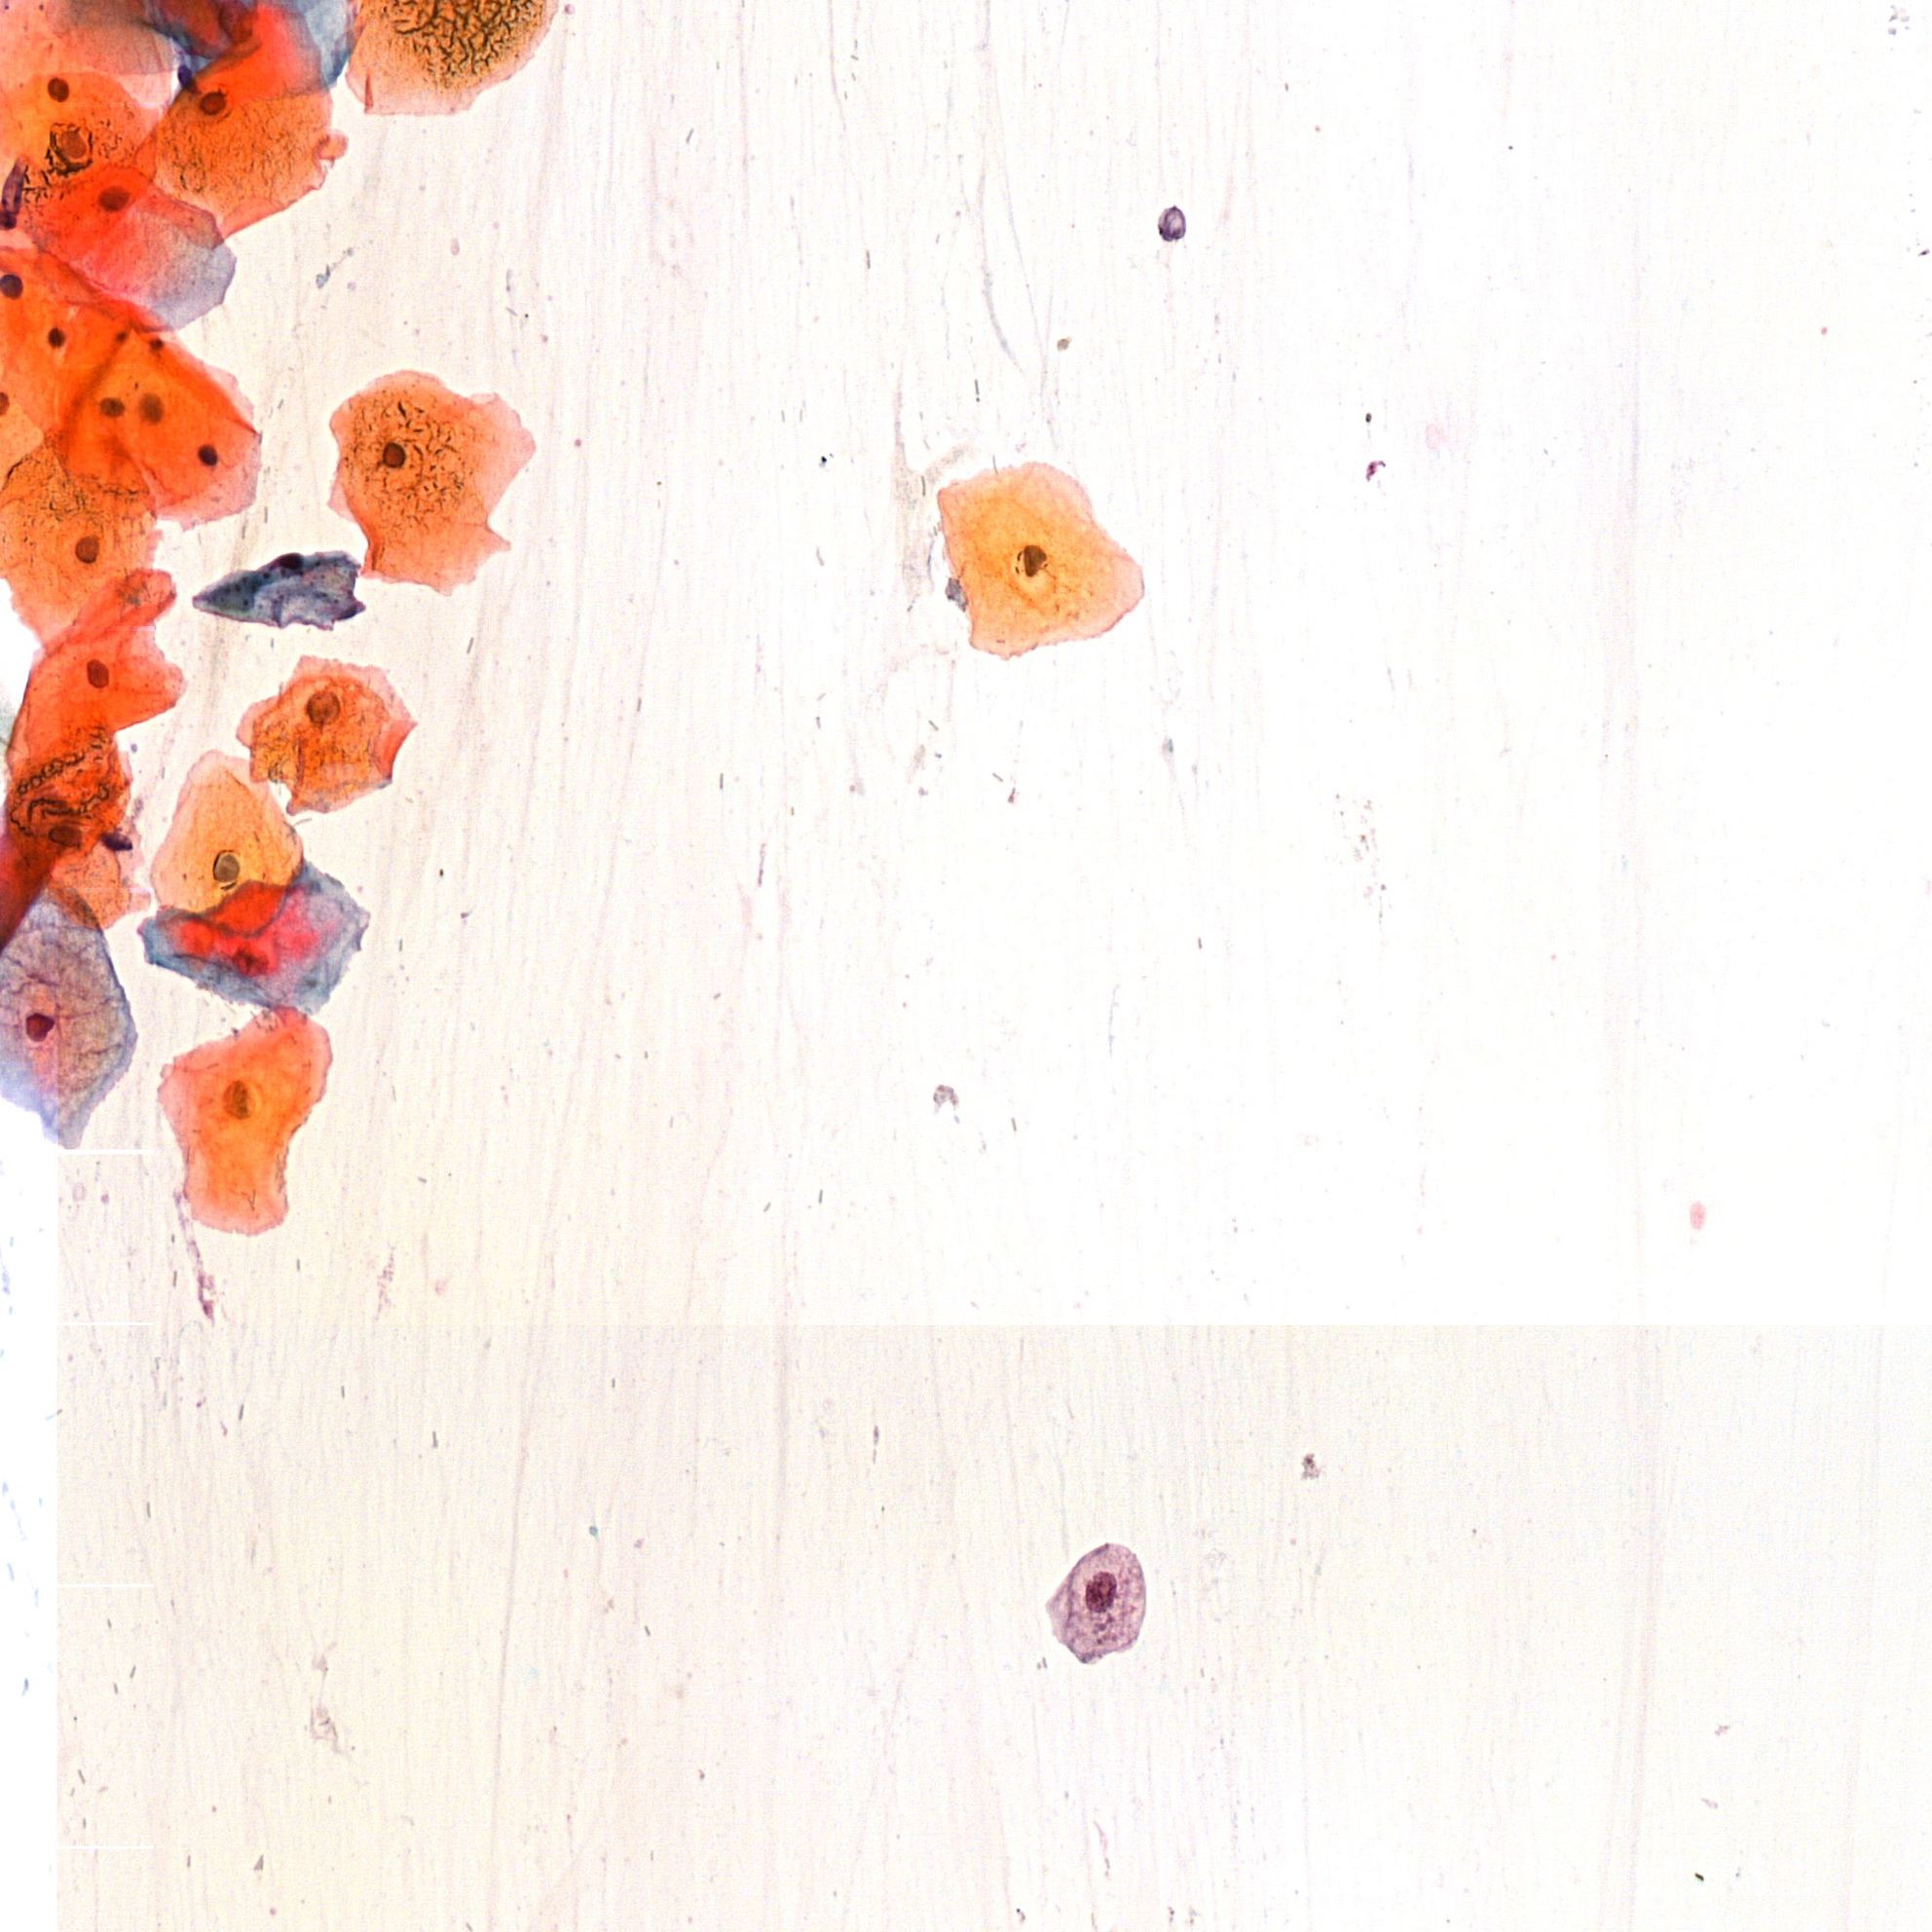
Papanicolaou-stained cervical smear.
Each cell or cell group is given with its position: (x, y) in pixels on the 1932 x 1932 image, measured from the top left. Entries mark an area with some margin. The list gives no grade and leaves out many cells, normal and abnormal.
Negative for intraepithelial lesion or malignancy (NILM): (423, 485); (1034, 557); (328, 725); (249, 884); (253, 1116)